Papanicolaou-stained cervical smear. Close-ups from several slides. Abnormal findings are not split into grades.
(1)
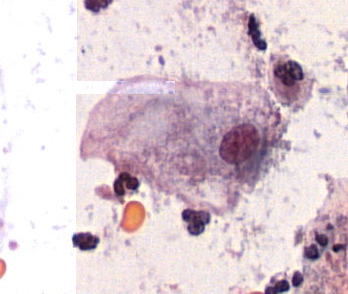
Read as normal cells (NILM).
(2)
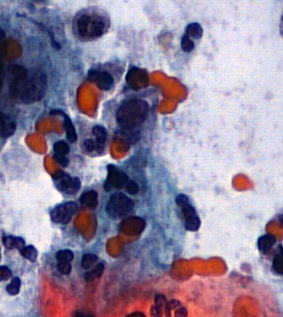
Not interpretable.
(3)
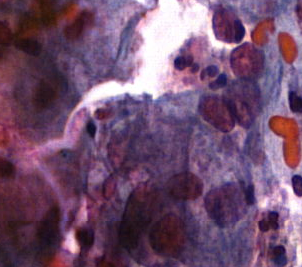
Read as normal cells (NILM).
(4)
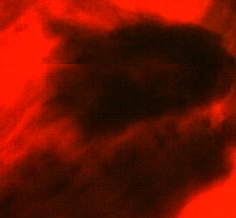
Read as not interpretable.
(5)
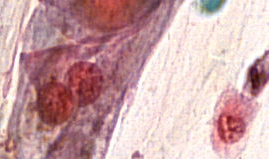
Interpretation: abnormal epithelial cells.
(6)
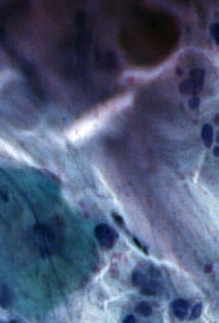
Seen here: normal cells (NILM).
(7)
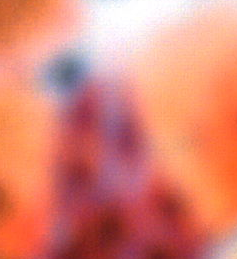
Not interpretable.
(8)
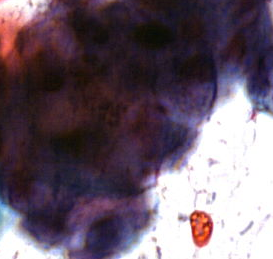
Classified as not interpretable.